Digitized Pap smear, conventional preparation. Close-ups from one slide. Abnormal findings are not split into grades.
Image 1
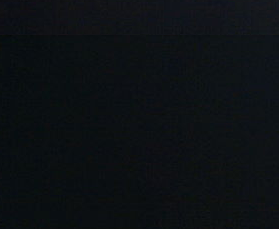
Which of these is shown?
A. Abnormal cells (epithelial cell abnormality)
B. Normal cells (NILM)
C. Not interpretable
C. Not interpretable
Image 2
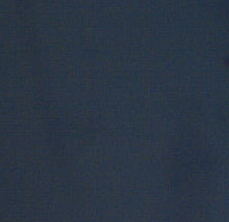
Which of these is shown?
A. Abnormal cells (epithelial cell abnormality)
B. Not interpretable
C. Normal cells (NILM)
B. Not interpretable